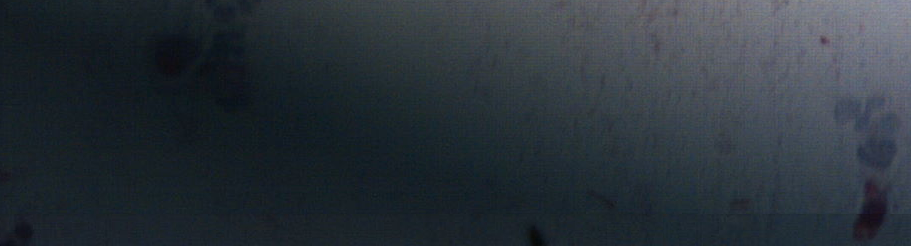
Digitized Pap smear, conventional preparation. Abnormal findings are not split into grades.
{"screening_result": "not interpretable"}